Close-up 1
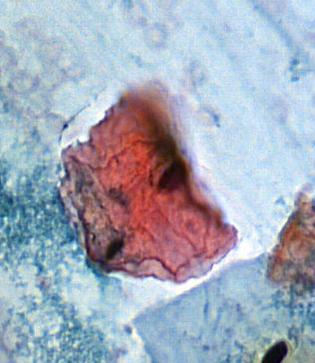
Cervical cytology (conventional smear), Papanicolaou stain.
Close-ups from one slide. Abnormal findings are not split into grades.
Not suitable for evaluation.
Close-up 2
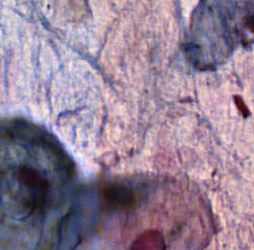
Classified as not suitable for evaluation.
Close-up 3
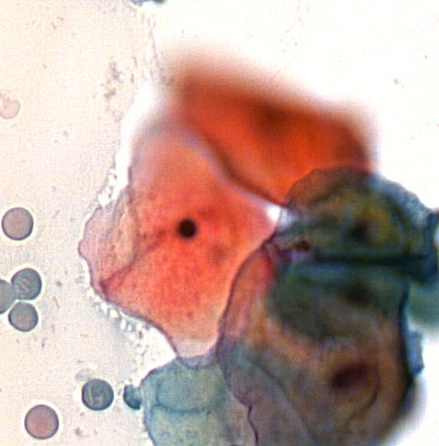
Not suitable for evaluation.
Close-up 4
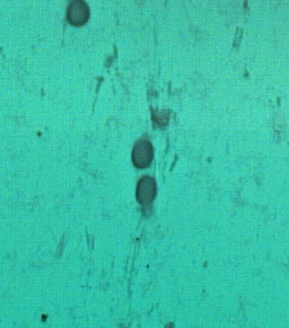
Not suitable for evaluation.
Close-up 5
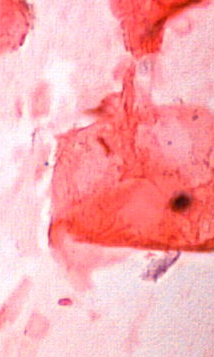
Interpretation: not suitable for evaluation.
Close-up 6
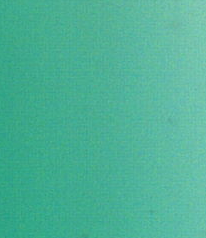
Not suitable for evaluation.
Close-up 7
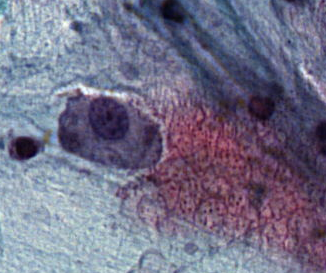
Not suitable for evaluation.
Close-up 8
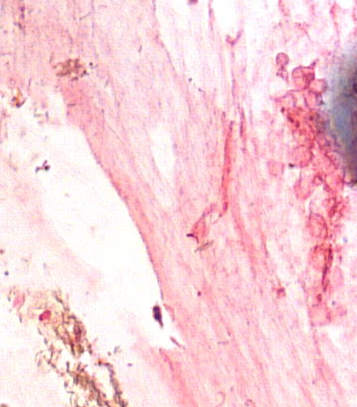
Seen here: not suitable for evaluation.